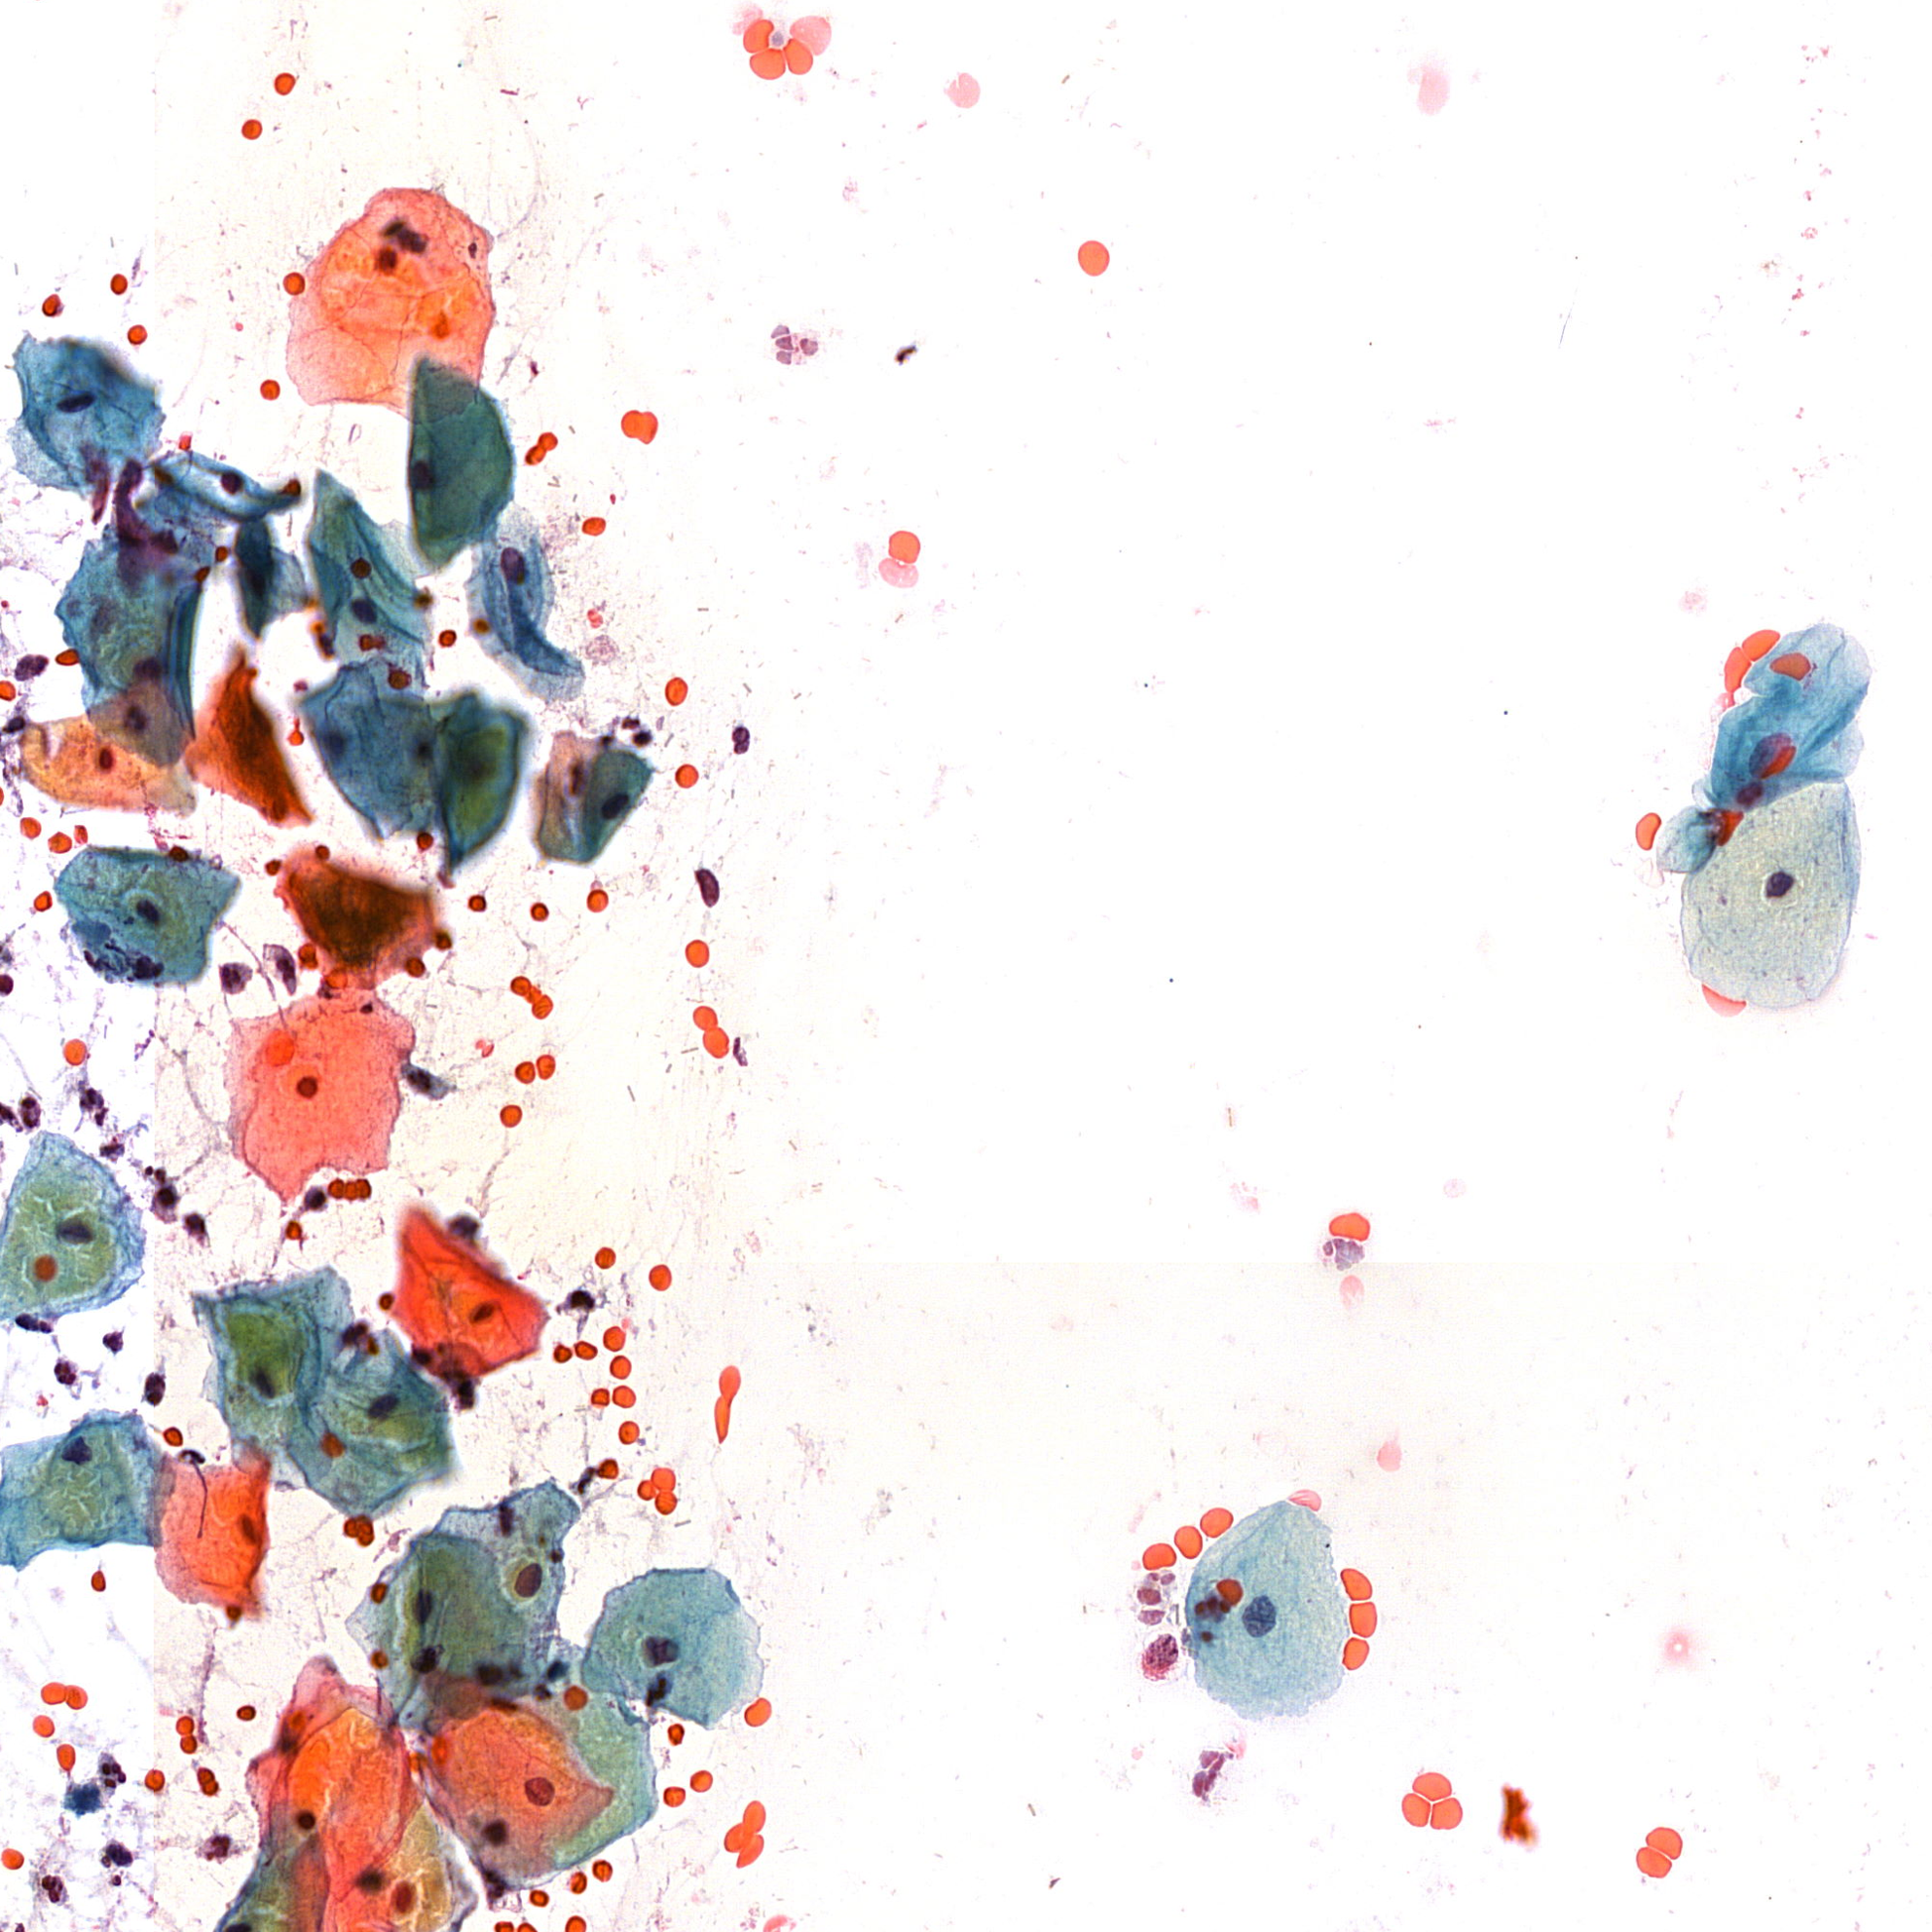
Cervical cytology (conventional smear), Papanicolaou stain.
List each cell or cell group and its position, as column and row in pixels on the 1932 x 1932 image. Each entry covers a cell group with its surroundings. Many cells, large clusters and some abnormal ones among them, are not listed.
Normal cells (NILM): column 157, row 921; column 323, row 1113; column 470, row 1304; column 1271, row 1614; column 680, row 1648